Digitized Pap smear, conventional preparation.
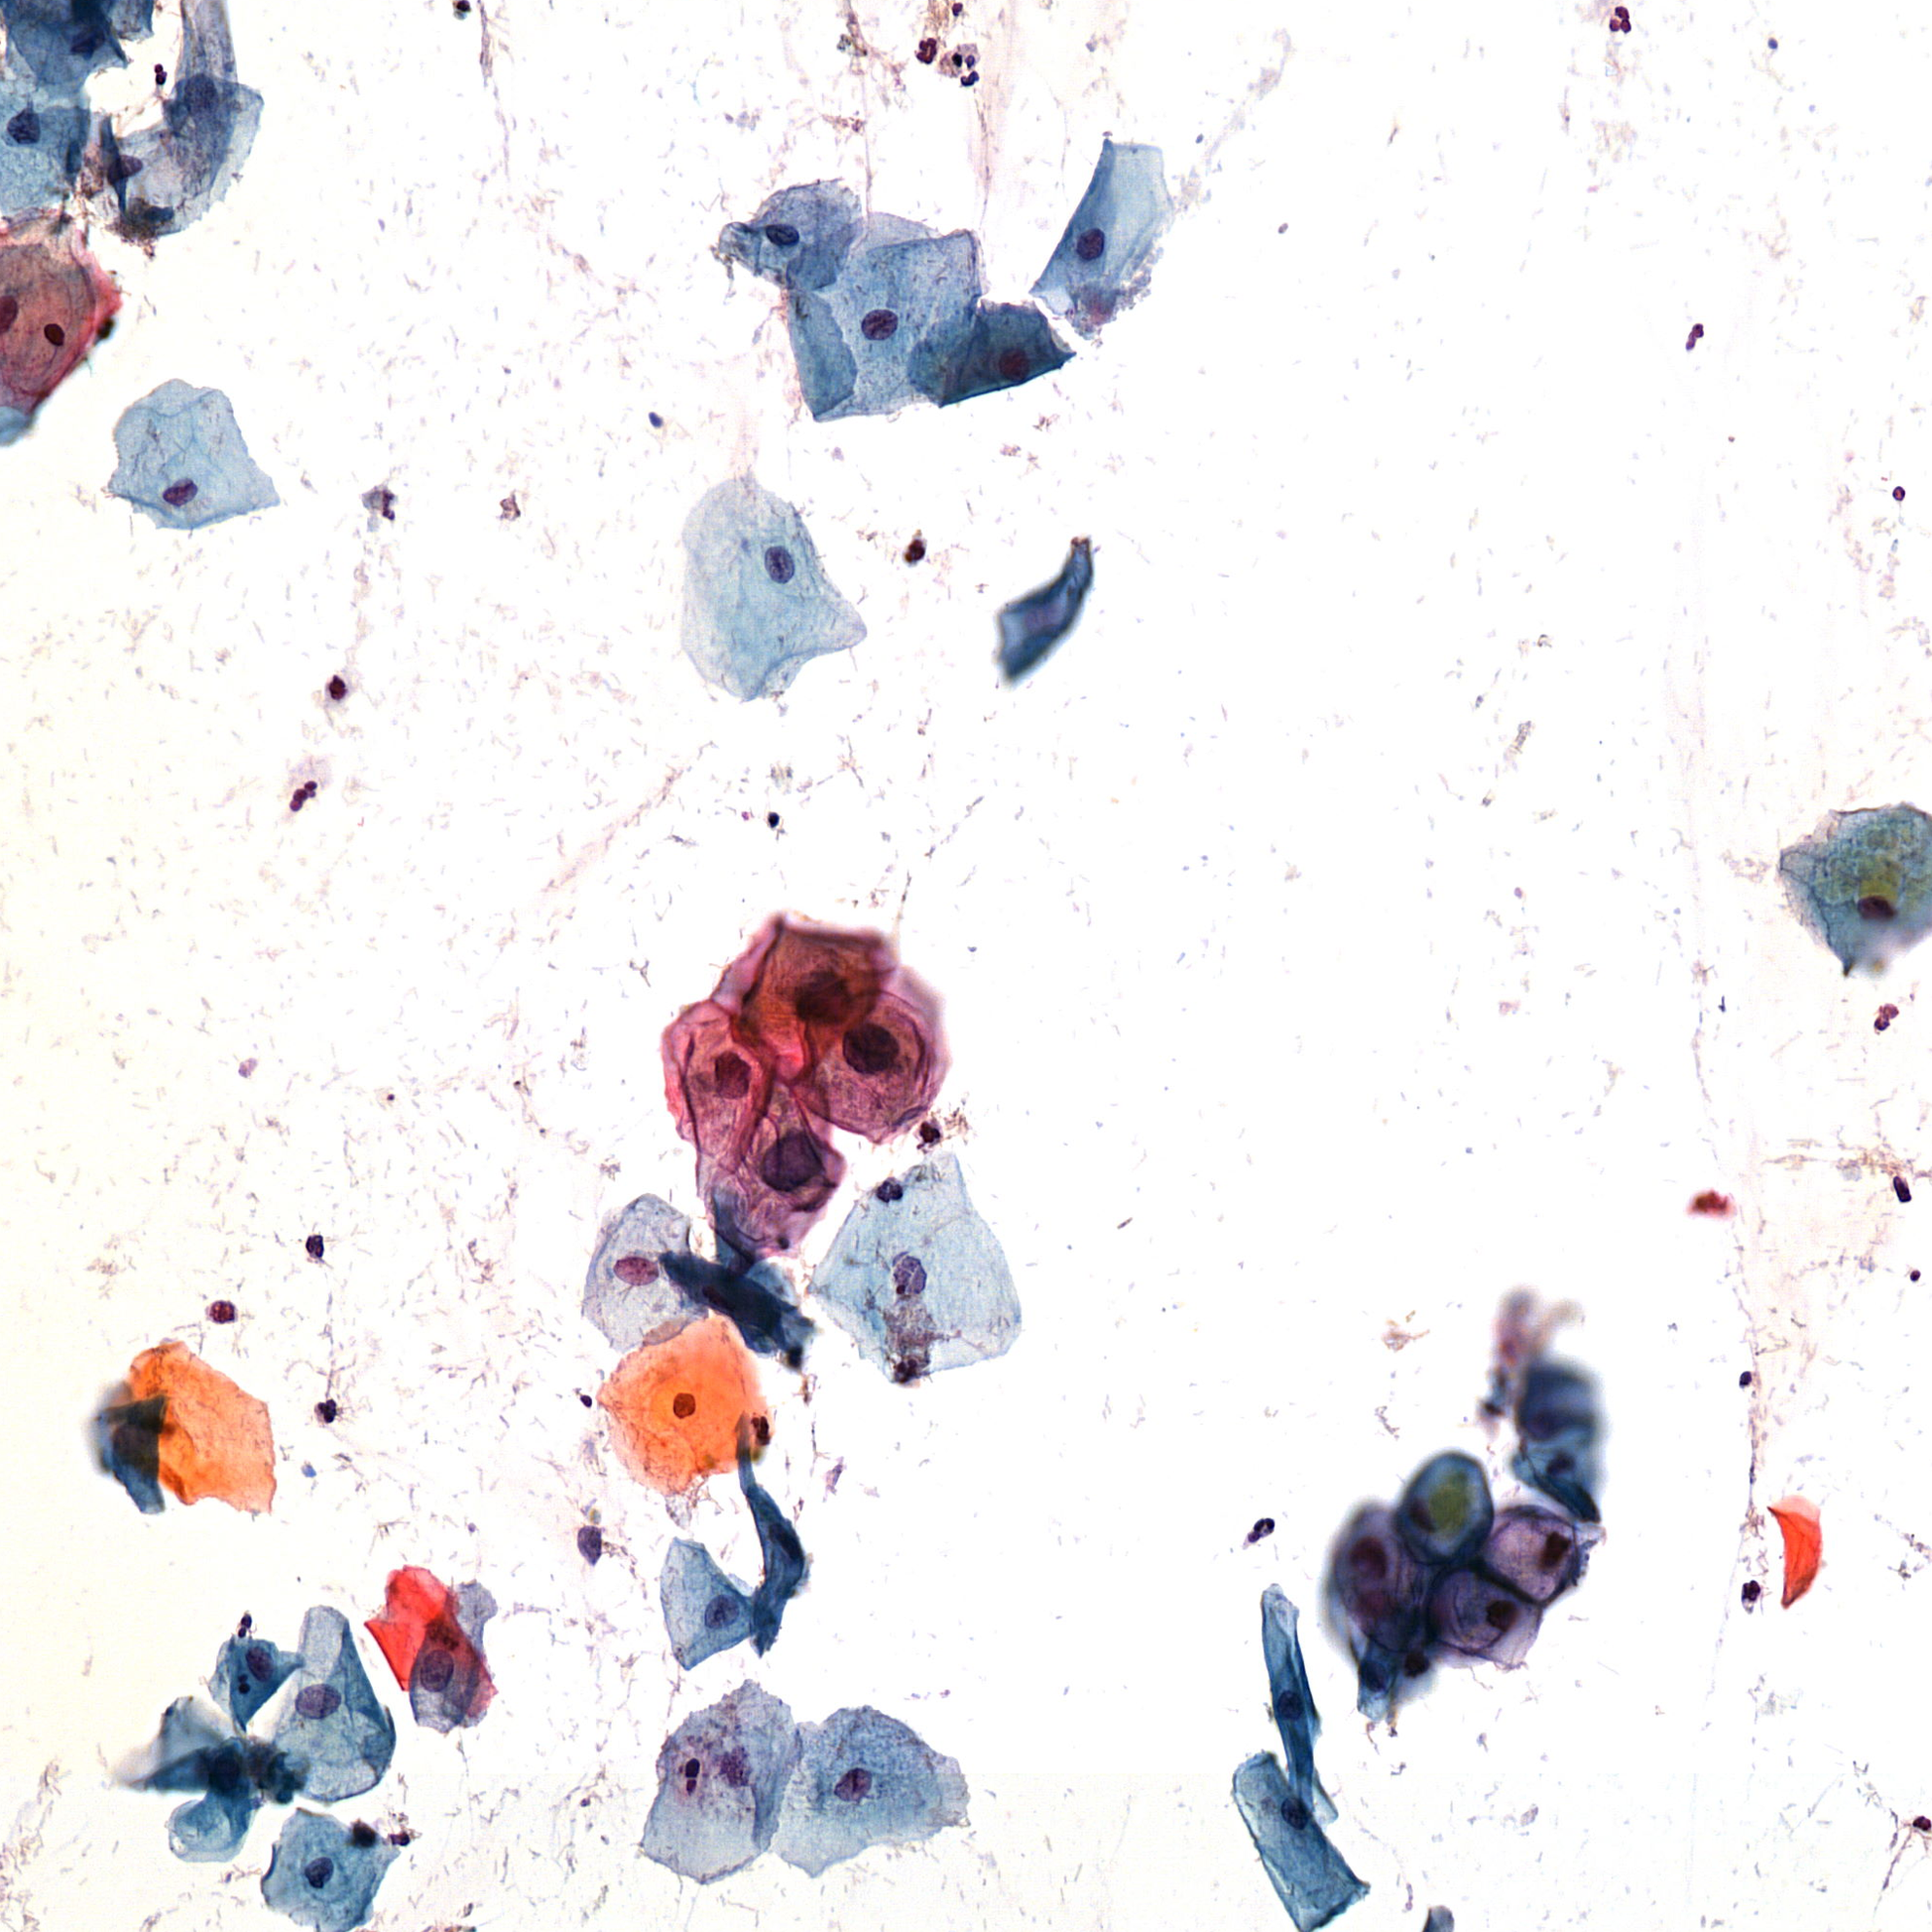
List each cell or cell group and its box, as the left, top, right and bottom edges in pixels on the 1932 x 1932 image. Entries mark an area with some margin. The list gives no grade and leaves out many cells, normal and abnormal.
1. Epithelial cell abnormality: left=574, top=833, right=1036, bottom=1336